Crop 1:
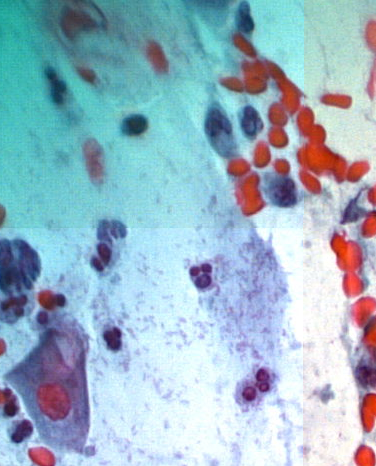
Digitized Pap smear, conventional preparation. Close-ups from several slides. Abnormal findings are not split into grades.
Classified as unsuitable for assessment.
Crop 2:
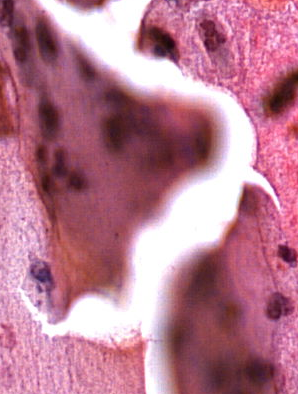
Interpretation: unsuitable for assessment.
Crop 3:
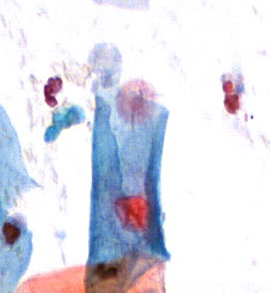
Classified as no epithelial abnormality (NILM).
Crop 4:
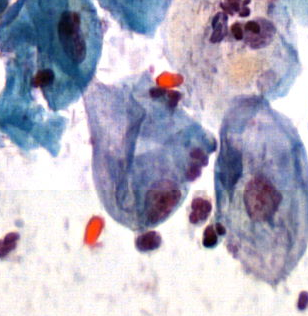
Interpretation: abnormal epithelial cells.